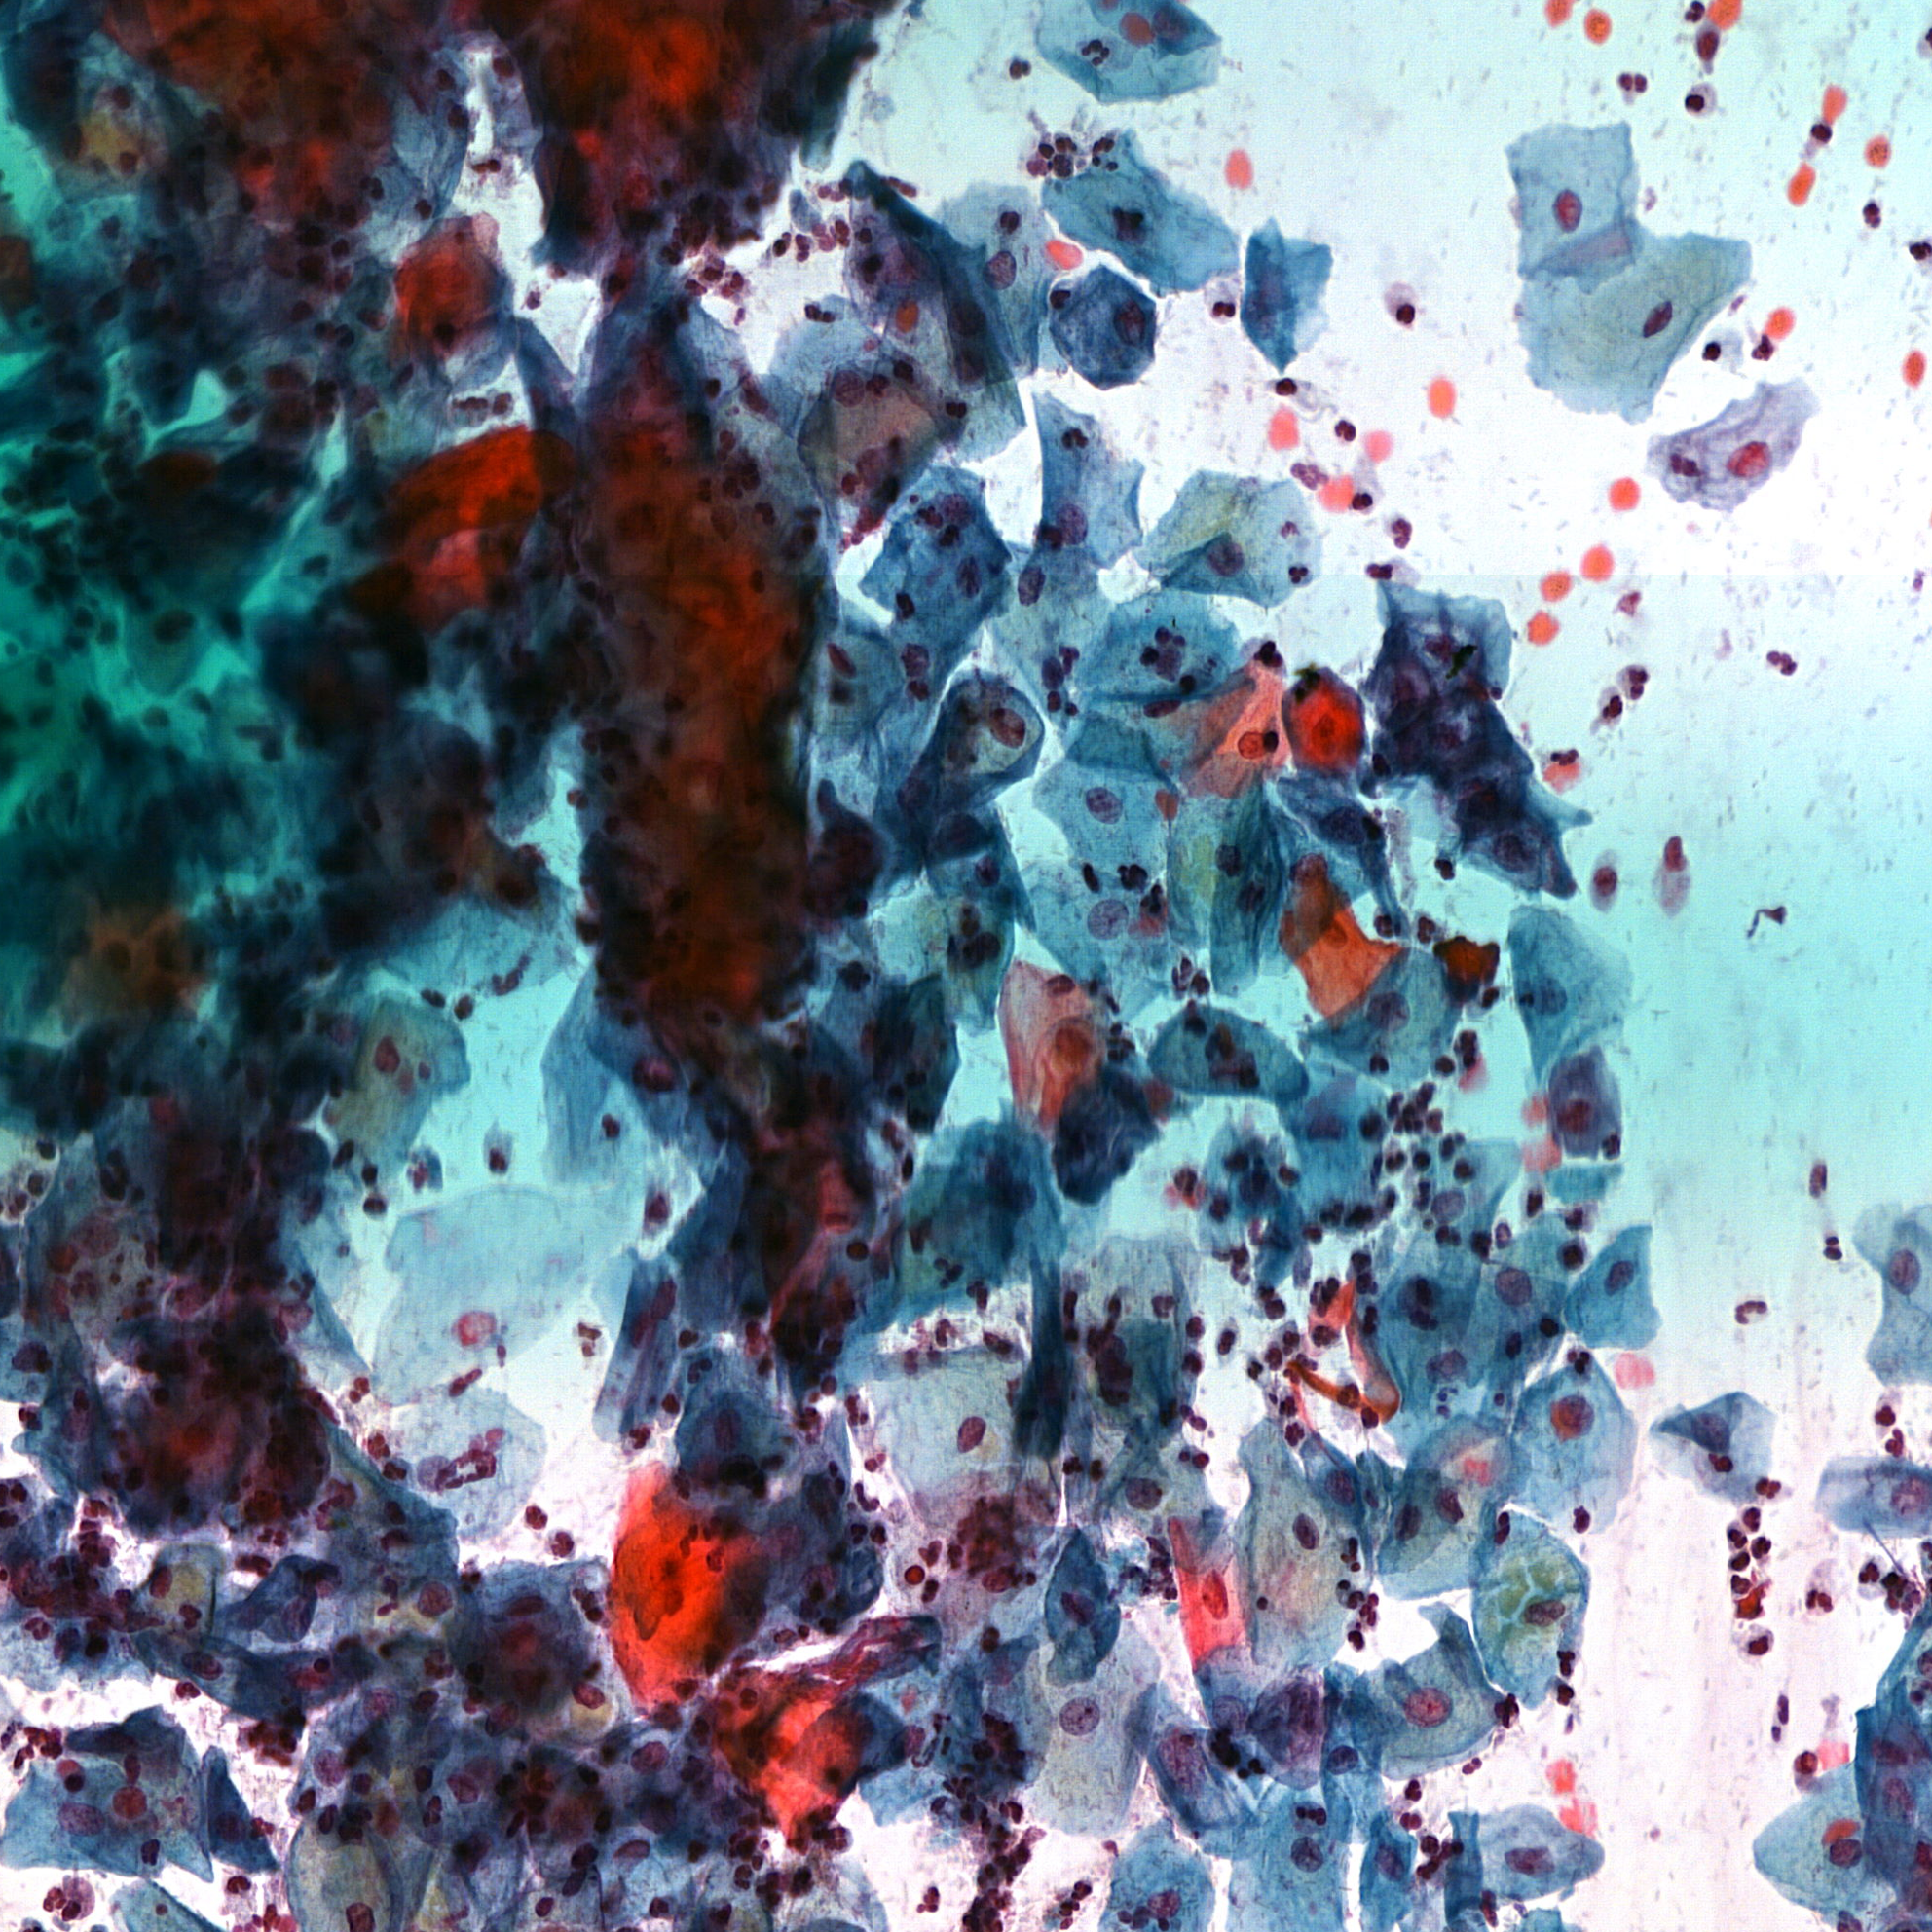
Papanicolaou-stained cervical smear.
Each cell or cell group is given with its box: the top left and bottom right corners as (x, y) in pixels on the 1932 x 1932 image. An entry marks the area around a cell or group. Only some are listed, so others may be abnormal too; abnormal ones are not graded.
- (1567, 297), (1900, 593): normal cells (NILM)
- (1586, 1308), (1861, 1586): normal cells (NILM)
- (1732, 1370), (1932, 1626): not interpretable
- (1667, 1552), (1932, 1932): normal cells (NILM)
- (0, 1625), (331, 1931): abnormal epithelial cells